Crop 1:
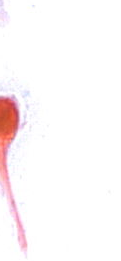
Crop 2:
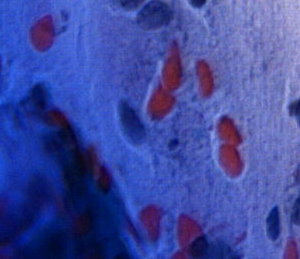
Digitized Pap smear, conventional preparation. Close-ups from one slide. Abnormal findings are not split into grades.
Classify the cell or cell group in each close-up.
Crop 1: unsuitable for assessment
Crop 2: unsuitable for assessment